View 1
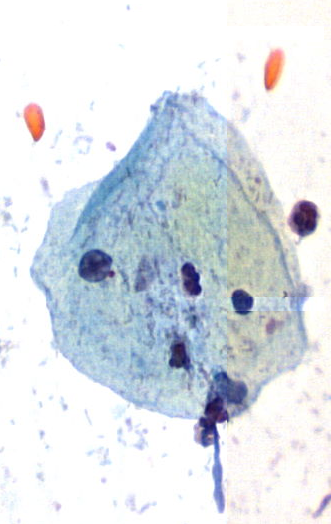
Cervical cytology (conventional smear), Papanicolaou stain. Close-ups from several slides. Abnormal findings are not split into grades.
Normal cells (NILM).
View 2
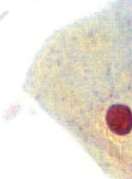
Seen here: not interpretable.
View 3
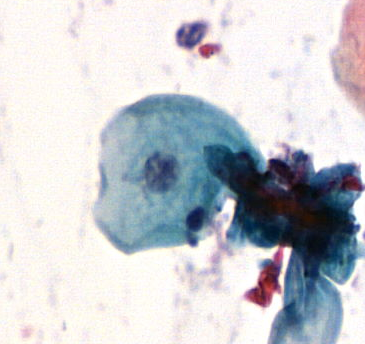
Interpretation: normal cells (NILM).
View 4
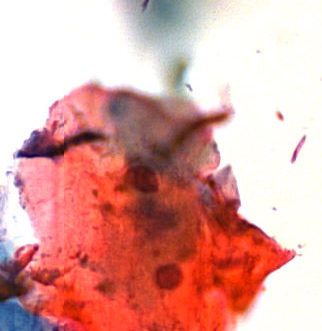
Classified as normal cells (NILM).